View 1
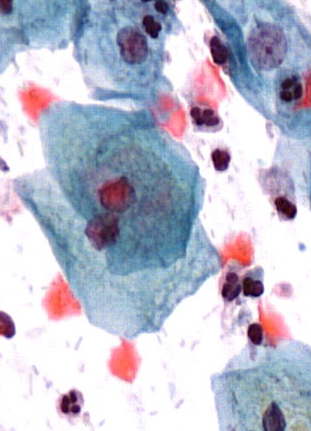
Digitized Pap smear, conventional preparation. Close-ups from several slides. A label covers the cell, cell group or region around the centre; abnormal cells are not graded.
Seen here: negative for intraepithelial lesion or malignancy (NILM).
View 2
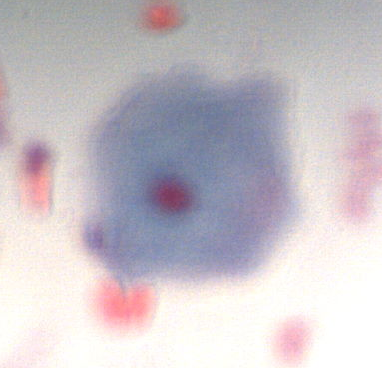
Classified as not suitable for evaluation.
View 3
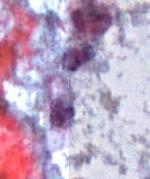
Interpretation: not suitable for evaluation.
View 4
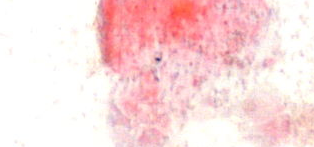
Seen here: not suitable for evaluation.